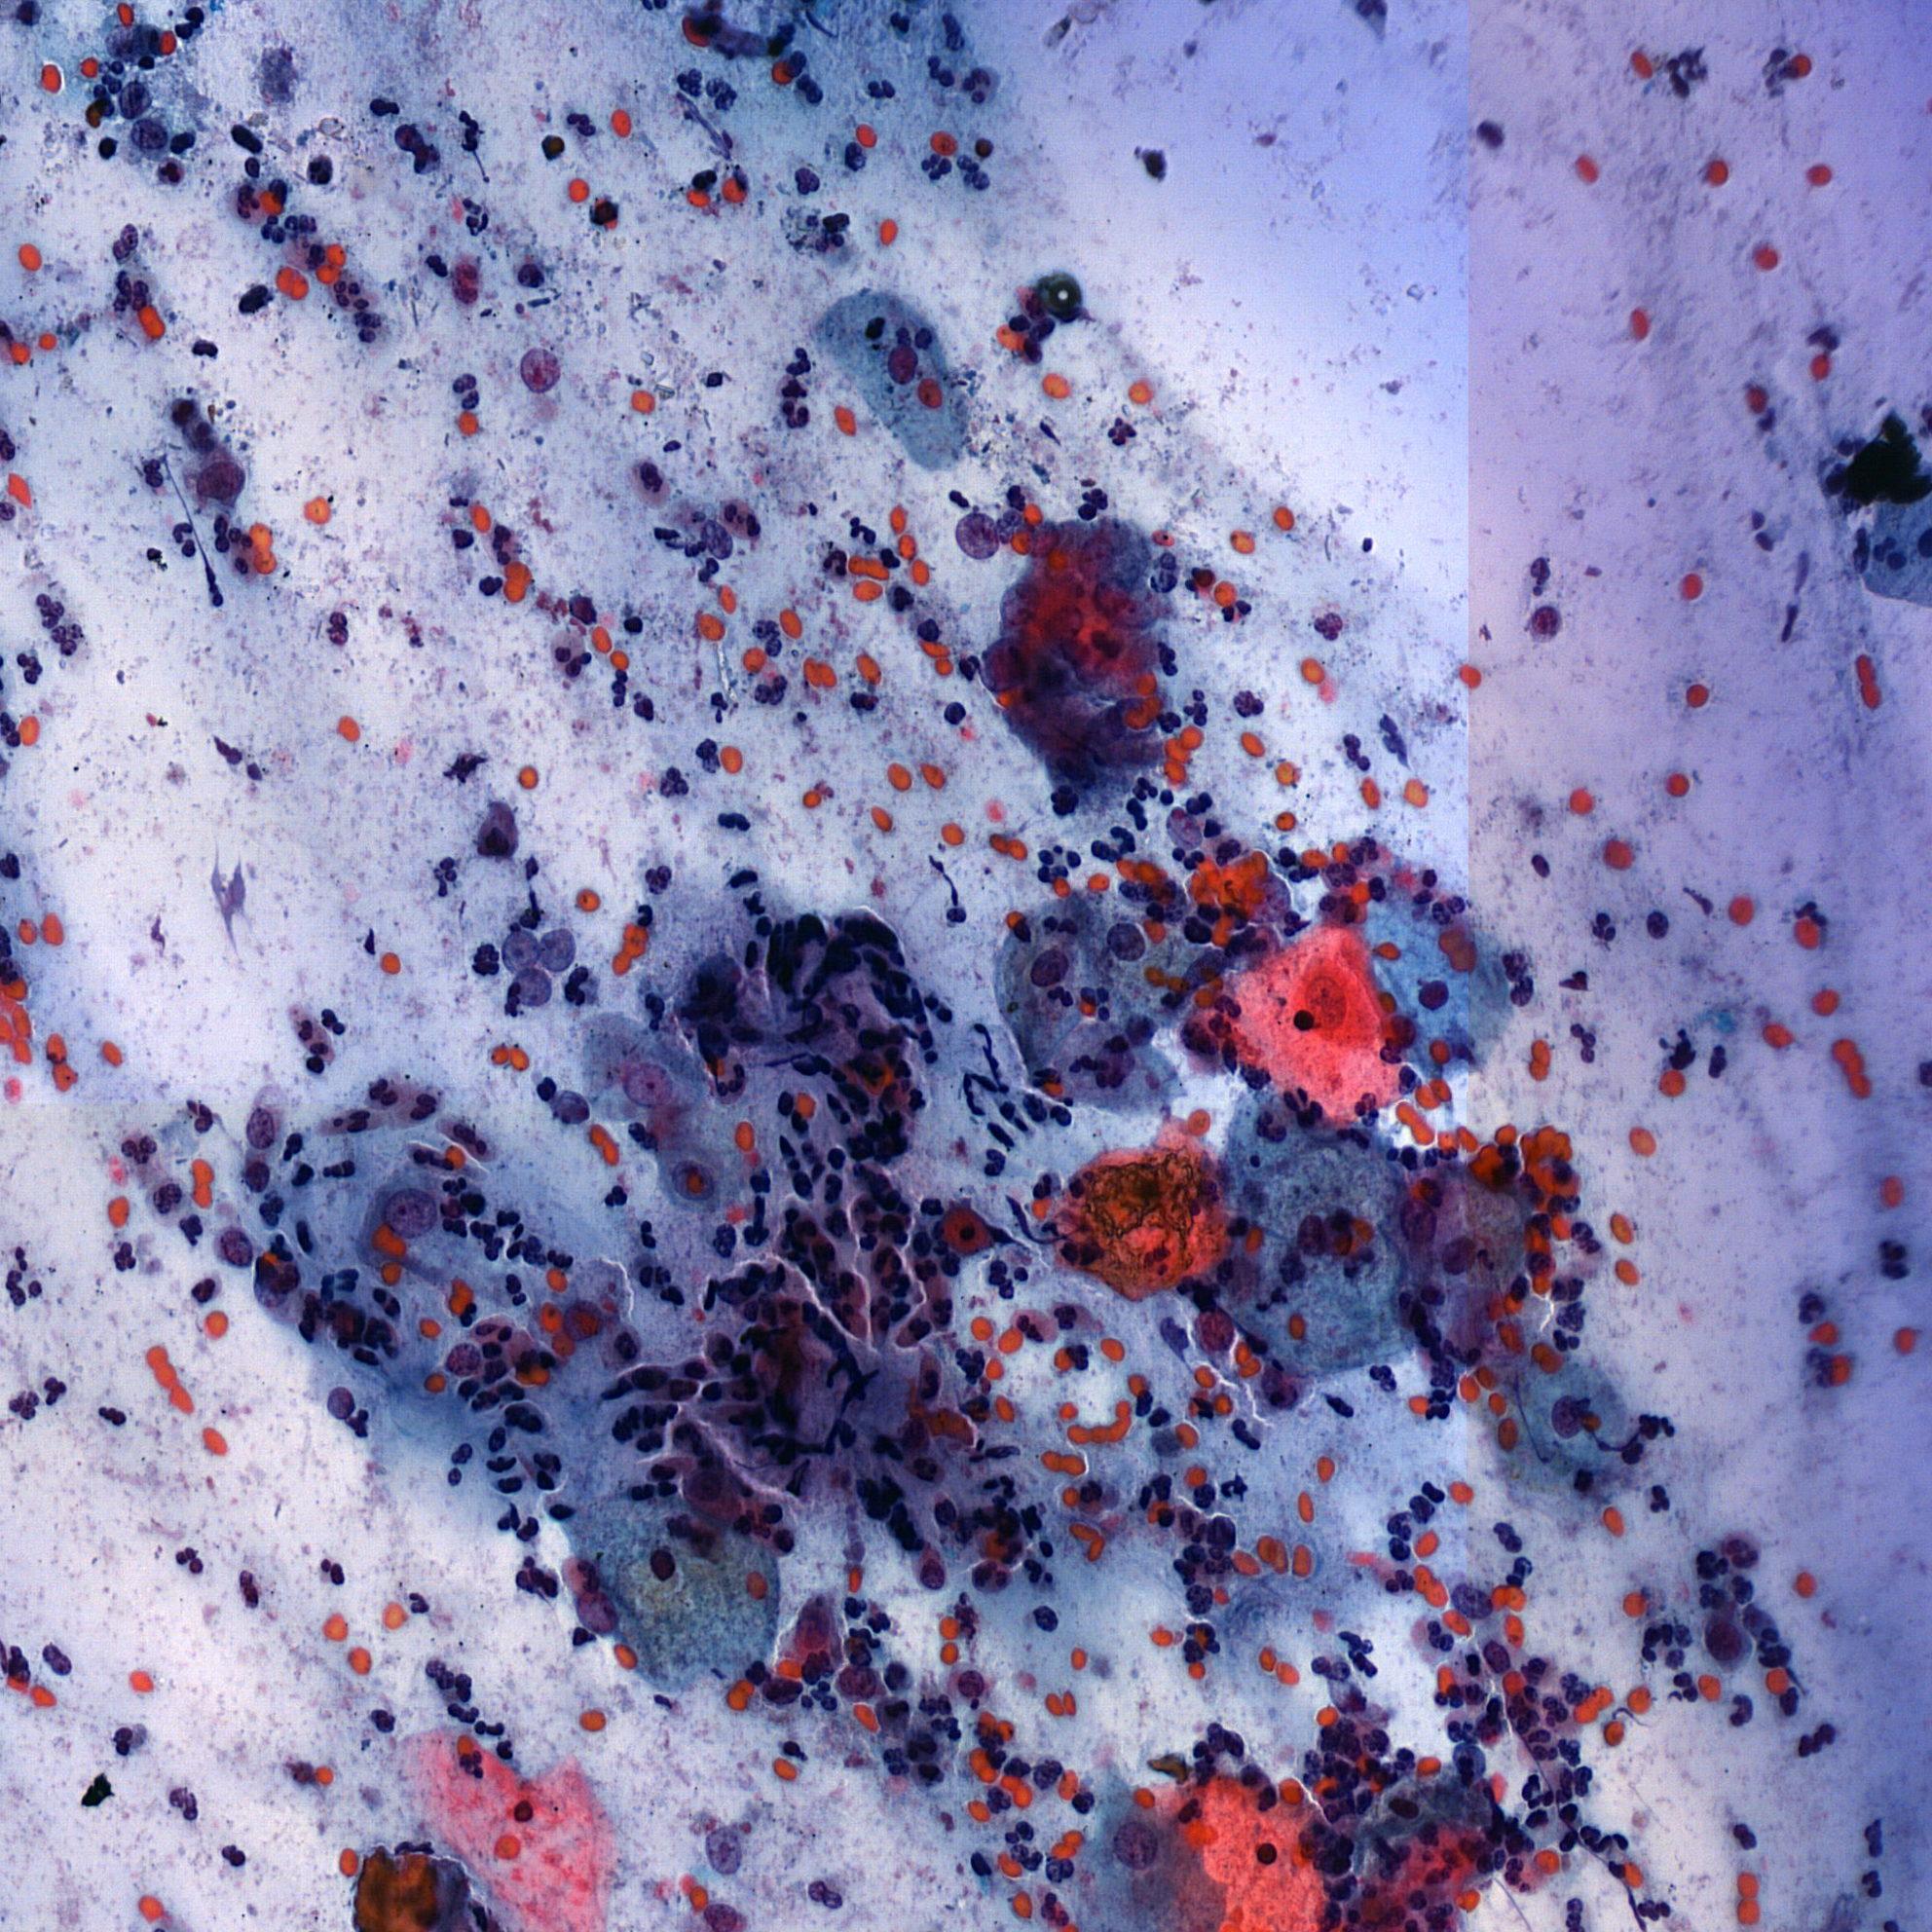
Conventional Pap smear, Papanicolaou stain, scanned with a 20x objective.
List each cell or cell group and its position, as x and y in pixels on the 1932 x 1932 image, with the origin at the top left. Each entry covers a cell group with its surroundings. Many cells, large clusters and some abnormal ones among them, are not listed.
Not interpretable at x=480, y=618
Not interpretable at x=1879, y=1140
Normal cells (NILM) at x=1135, y=1220
Not interpretable at x=1384, y=1428
Not interpretable at x=1855, y=1498
Normal cells (NILM) at x=665, y=1656
Not interpretable at x=1802, y=1803
Normal cells (NILM) at x=556, y=1839
Normal cells (NILM) at x=1238, y=1841